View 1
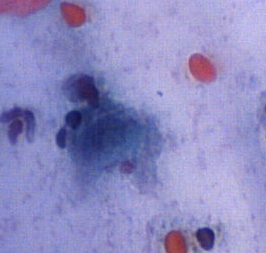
Digitized Pap smear, conventional preparation.
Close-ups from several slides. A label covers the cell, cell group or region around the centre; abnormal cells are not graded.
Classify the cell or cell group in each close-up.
Not interpretable.
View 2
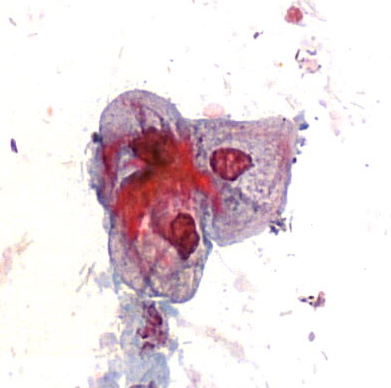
Read as abnormal epithelial cells.